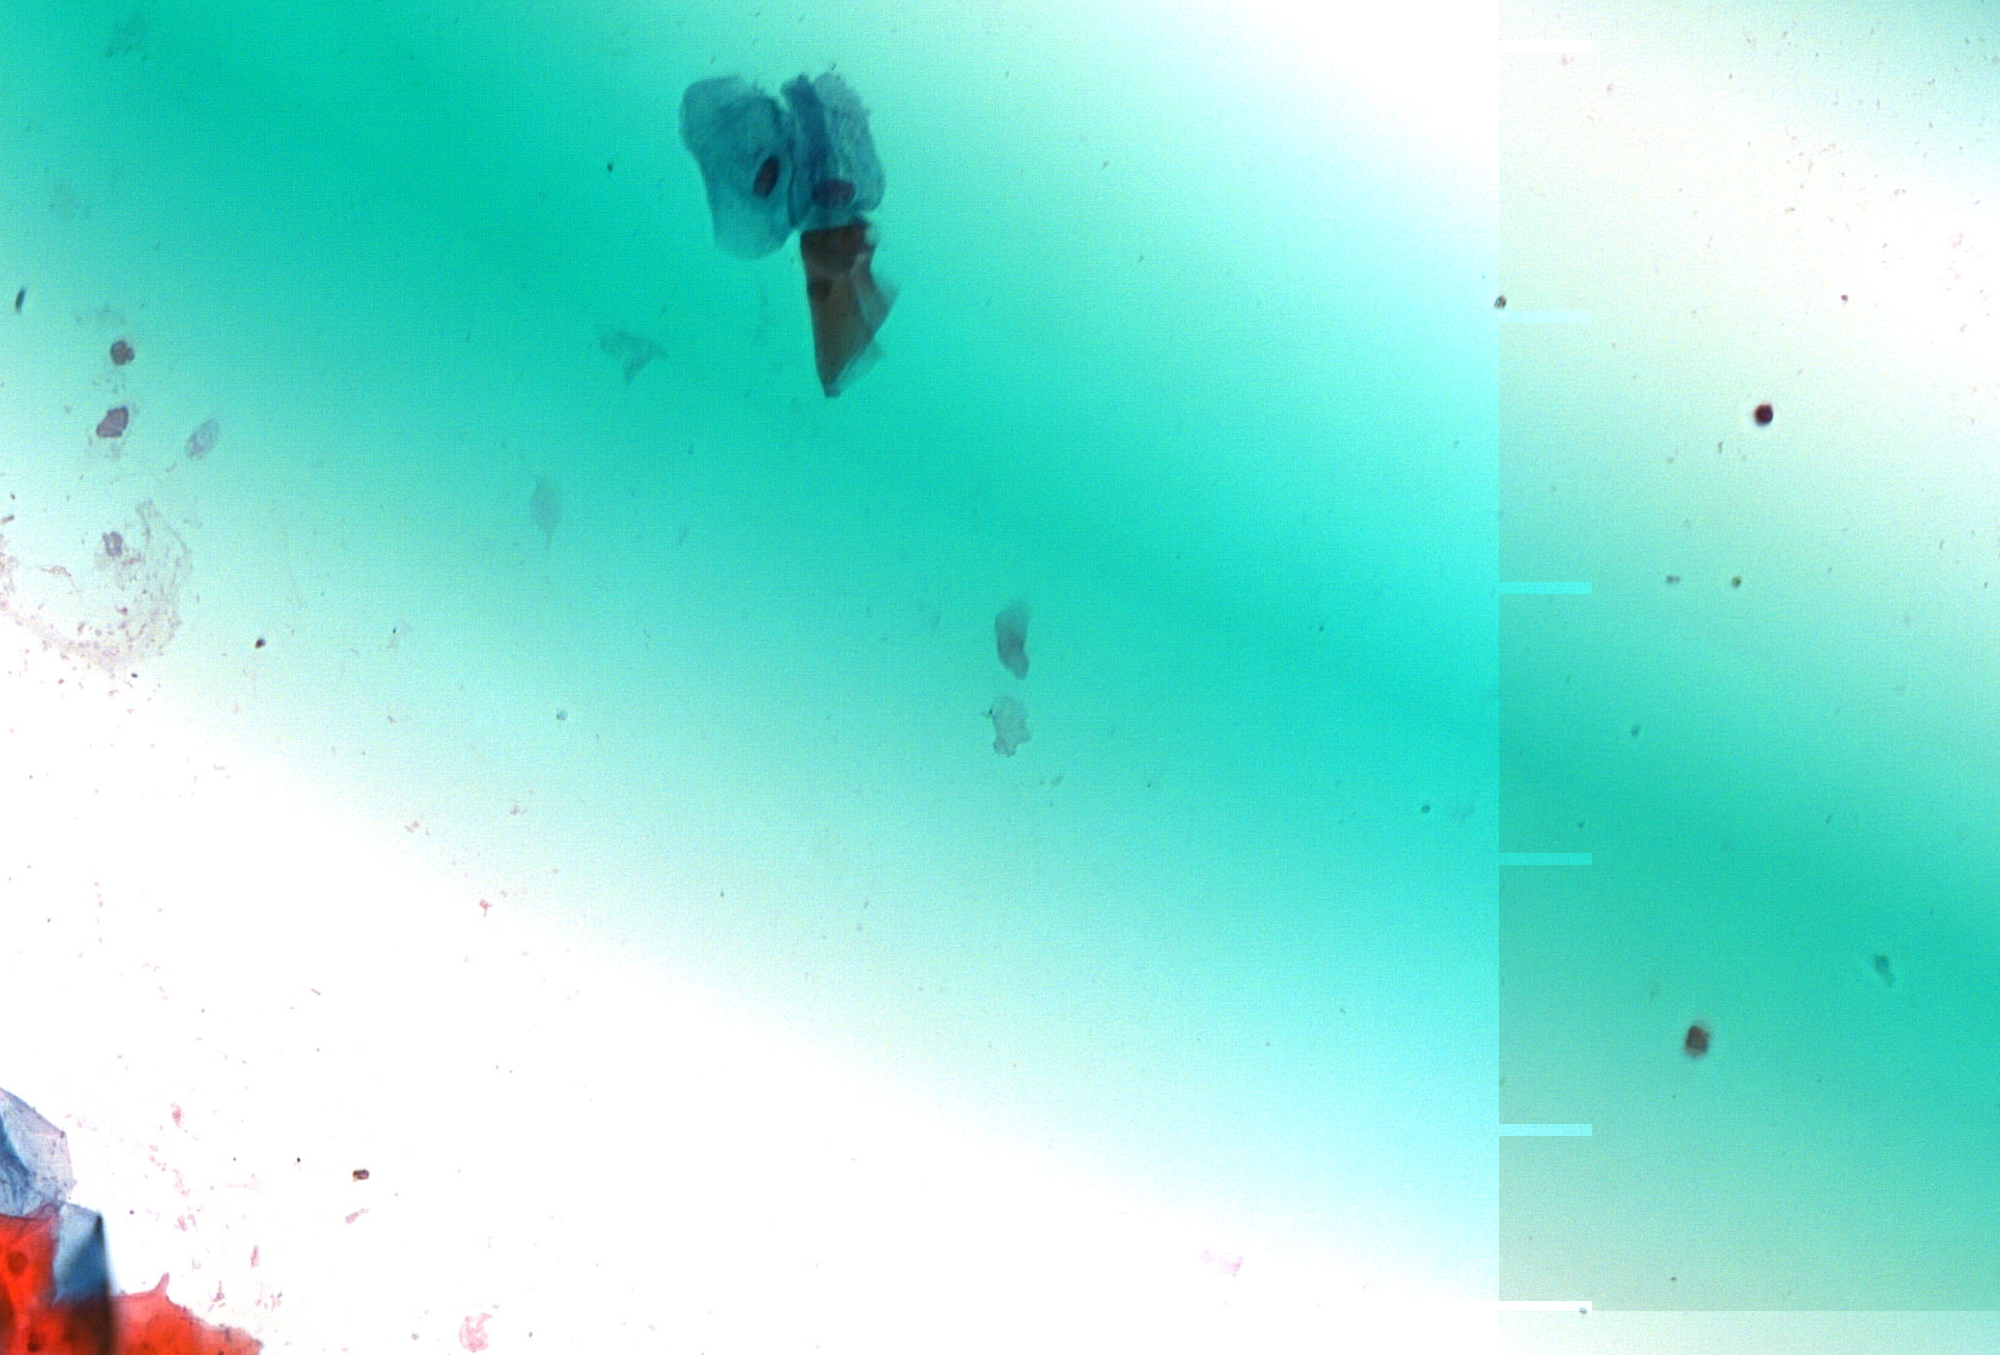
Cervical cytology (conventional smear), Papanicolaou stain.
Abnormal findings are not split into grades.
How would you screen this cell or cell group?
Classified as unsuitable for assessment.